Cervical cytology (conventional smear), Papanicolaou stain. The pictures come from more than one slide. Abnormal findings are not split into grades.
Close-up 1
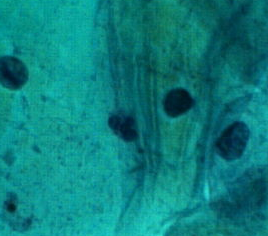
{"screening_result": "normal cells (NILM)"}
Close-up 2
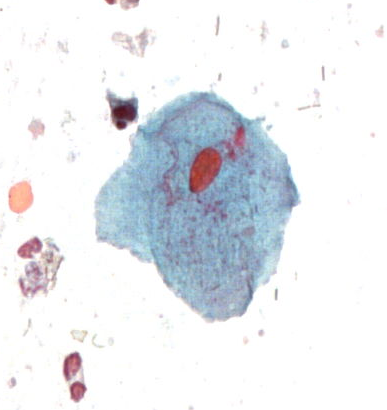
{"screening_result": "normal cells (NILM)"}
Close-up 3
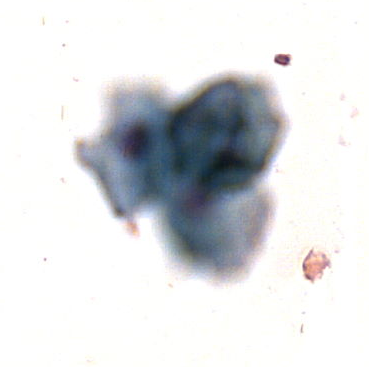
{"screening_result": "not interpretable"}